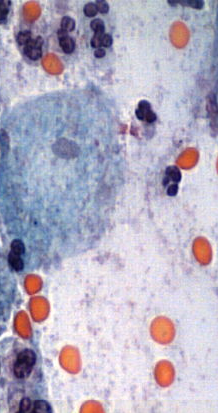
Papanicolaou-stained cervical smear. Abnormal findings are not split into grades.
Not interpretable.